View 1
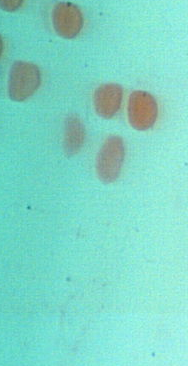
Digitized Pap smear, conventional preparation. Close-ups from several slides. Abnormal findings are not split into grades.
Screening result: not suitable for evaluation
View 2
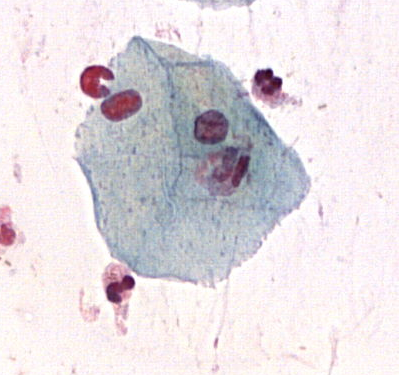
Screening result: normal, NILM
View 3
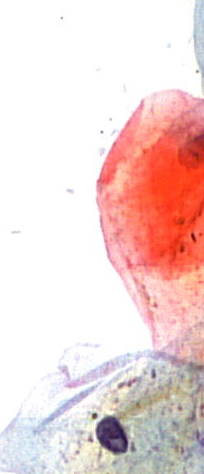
Screening result: not suitable for evaluation
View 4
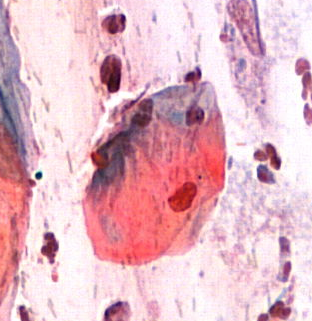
Screening result: normal, NILM
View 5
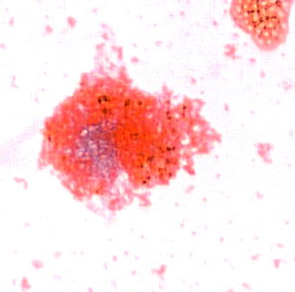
Screening result: not suitable for evaluation